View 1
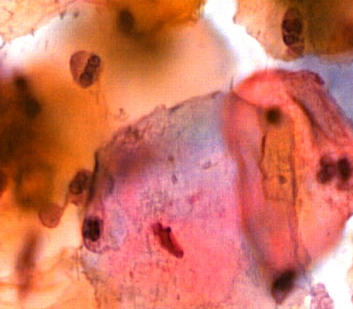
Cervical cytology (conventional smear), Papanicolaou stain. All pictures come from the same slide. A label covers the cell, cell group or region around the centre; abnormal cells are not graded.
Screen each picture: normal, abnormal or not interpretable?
Classified as no epithelial abnormality (NILM).
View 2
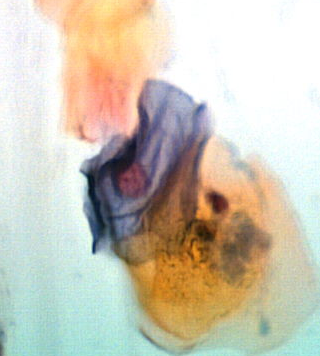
Read as no epithelial abnormality (NILM).
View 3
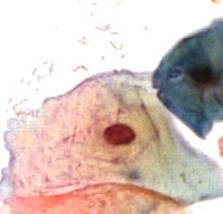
Seen here: no epithelial abnormality (NILM).
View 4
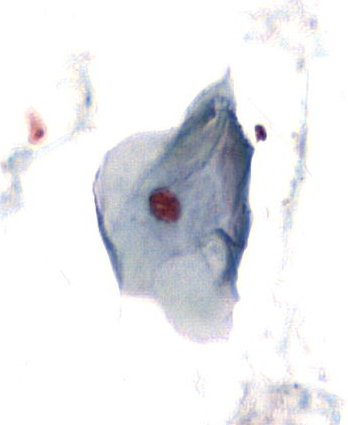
Read as no epithelial abnormality (NILM).
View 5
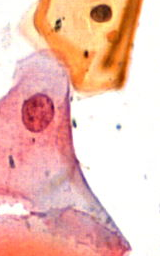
Classified as no epithelial abnormality (NILM).